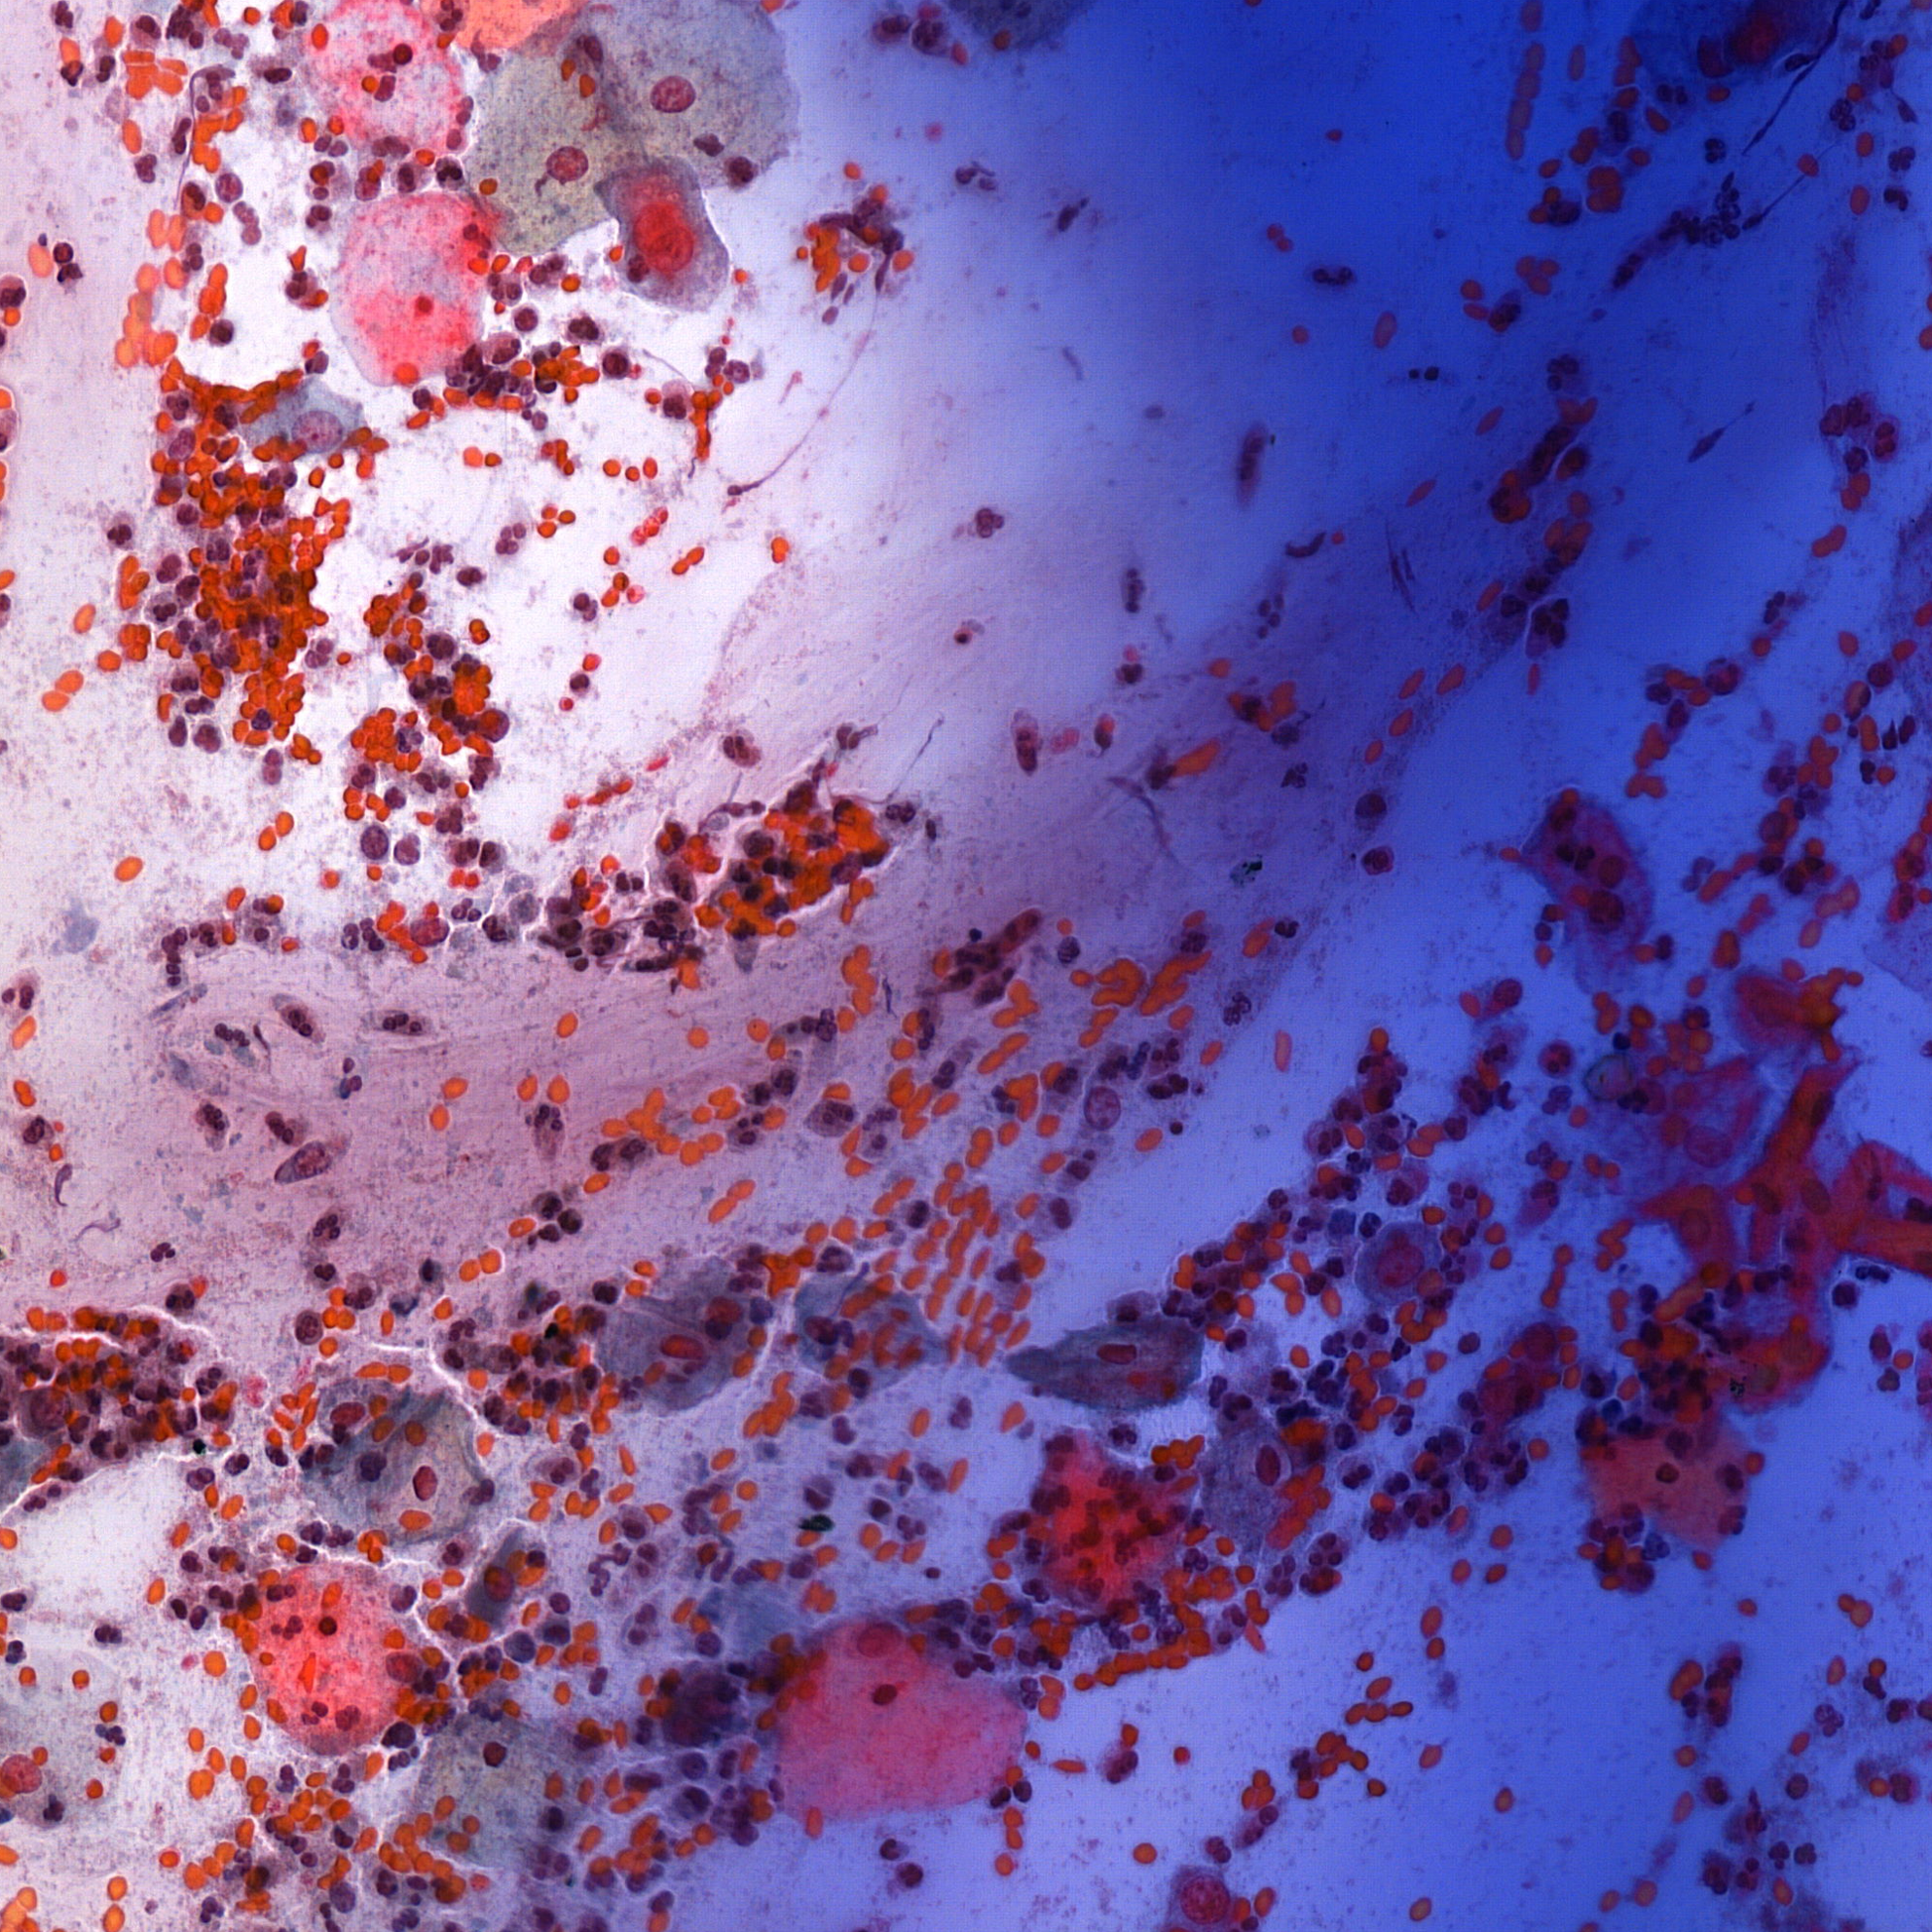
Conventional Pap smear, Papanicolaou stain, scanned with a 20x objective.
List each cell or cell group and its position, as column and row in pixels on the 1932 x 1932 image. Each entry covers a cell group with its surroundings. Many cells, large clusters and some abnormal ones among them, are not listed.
Epithelial cell abnormality at column 660, row 236
Not interpretable at column 464, row 709
Not interpretable at column 399, row 1192
Not interpretable at column 5, row 1622
Normal cells (NILM) at column 348, row 1662
Not interpretable at column 1522, row 1867